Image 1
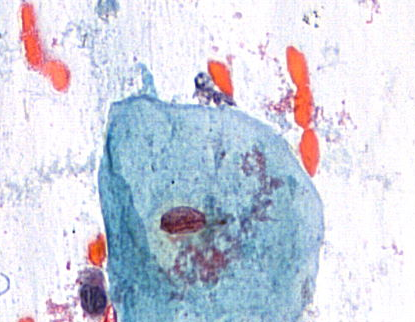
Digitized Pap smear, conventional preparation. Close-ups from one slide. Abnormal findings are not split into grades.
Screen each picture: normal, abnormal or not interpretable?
Read as normal cells (NILM).
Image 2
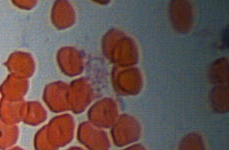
Not suitable for evaluation.
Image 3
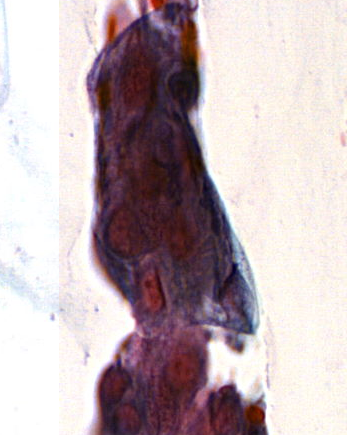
Seen here: normal cells (NILM).
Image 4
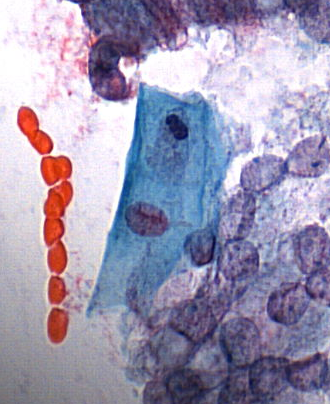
Normal cells (NILM).
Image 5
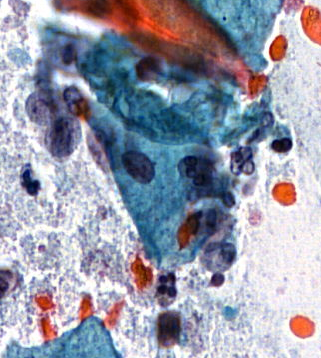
Seen here: normal cells (NILM).
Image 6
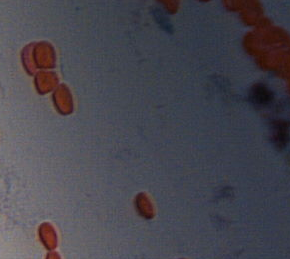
Read as not suitable for evaluation.